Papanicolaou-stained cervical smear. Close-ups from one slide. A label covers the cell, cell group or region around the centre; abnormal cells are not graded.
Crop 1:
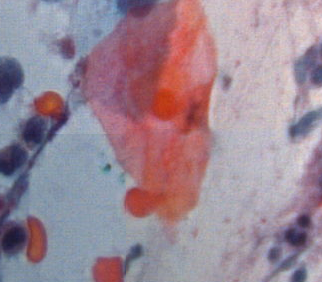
{"screening_result": "normal cells (NILM)"}
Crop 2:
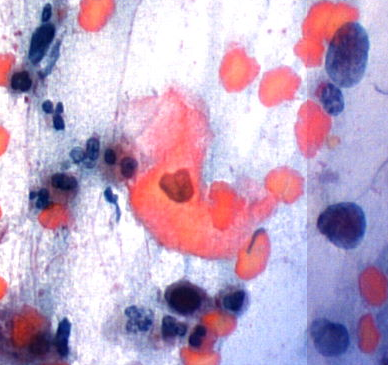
{"screening_result": "abnormal cells (epithelial cell abnormality)"}
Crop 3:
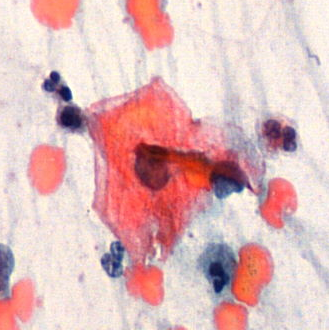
{"screening_result": "abnormal cells (epithelial cell abnormality)"}